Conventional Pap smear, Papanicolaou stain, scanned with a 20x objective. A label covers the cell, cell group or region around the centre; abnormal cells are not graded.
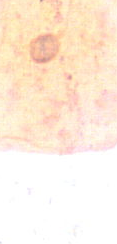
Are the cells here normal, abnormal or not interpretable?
Read as not interpretable.